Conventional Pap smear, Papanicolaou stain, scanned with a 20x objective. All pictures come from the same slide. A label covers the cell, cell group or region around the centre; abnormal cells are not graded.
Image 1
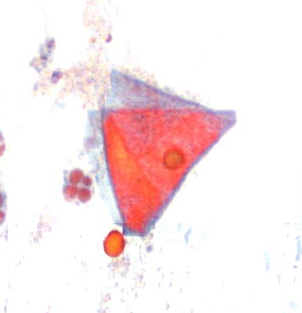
Screening result: normal, NILM
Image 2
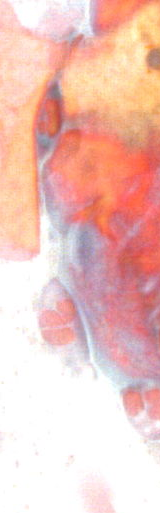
Screening result: unsuitable for assessment
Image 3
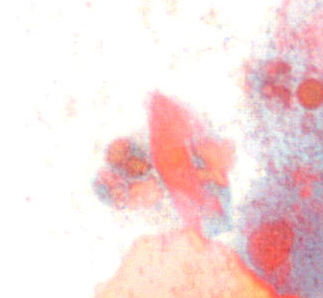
Screening result: unsuitable for assessment
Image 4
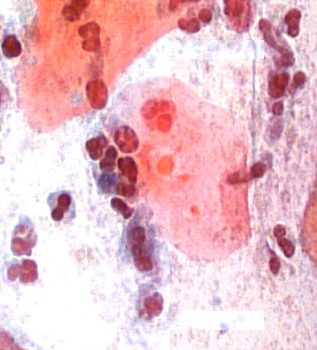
Screening result: normal, NILM
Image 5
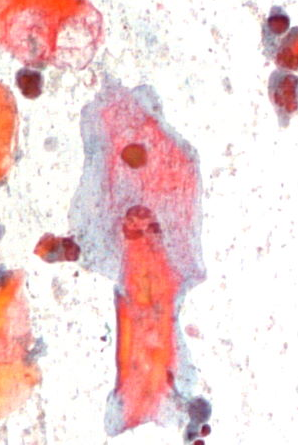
Screening result: normal, NILM